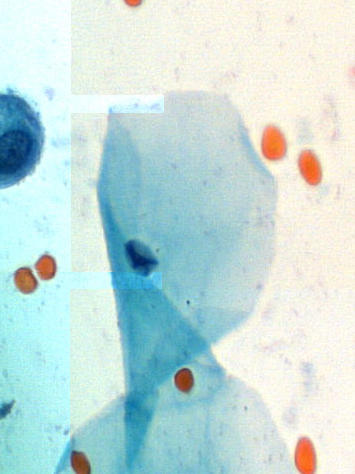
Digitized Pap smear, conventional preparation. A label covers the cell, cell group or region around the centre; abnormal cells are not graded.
Seen here: normal cells (NILM).